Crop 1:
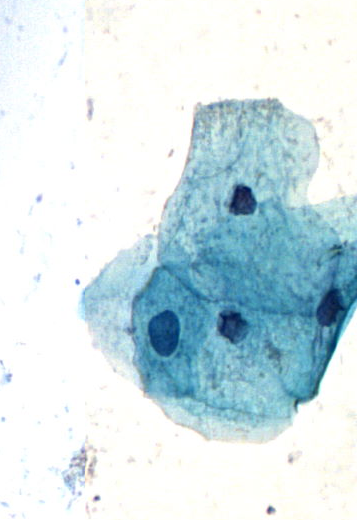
Conventional Pap smear, Papanicolaou stain, scanned with a 20x objective.
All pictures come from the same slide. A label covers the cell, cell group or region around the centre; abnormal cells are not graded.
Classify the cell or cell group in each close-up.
Seen here: abnormal cells (epithelial cell abnormality).
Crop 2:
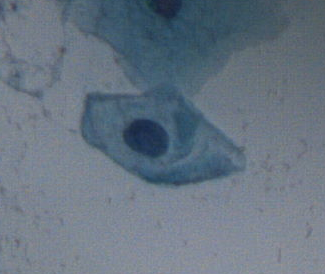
Seen here: abnormal cells (epithelial cell abnormality).
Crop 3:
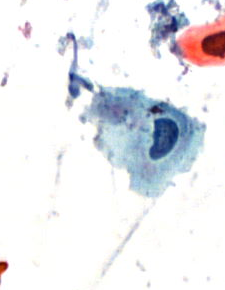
Interpretation: abnormal cells (epithelial cell abnormality).